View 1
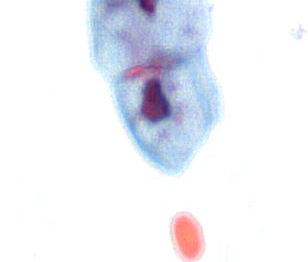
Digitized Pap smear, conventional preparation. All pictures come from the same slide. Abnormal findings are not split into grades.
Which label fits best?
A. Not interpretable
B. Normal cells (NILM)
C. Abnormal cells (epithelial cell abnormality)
A. Not interpretable
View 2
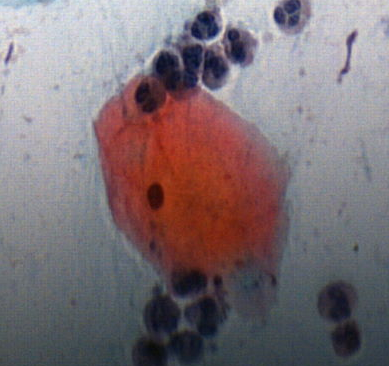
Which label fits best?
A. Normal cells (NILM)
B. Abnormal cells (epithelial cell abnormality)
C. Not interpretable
A. Normal cells (NILM)
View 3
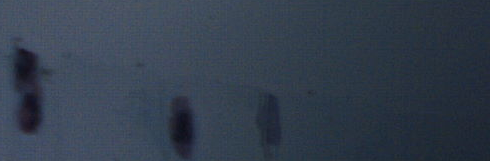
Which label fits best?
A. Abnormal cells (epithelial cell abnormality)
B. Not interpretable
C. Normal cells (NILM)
B. Not interpretable